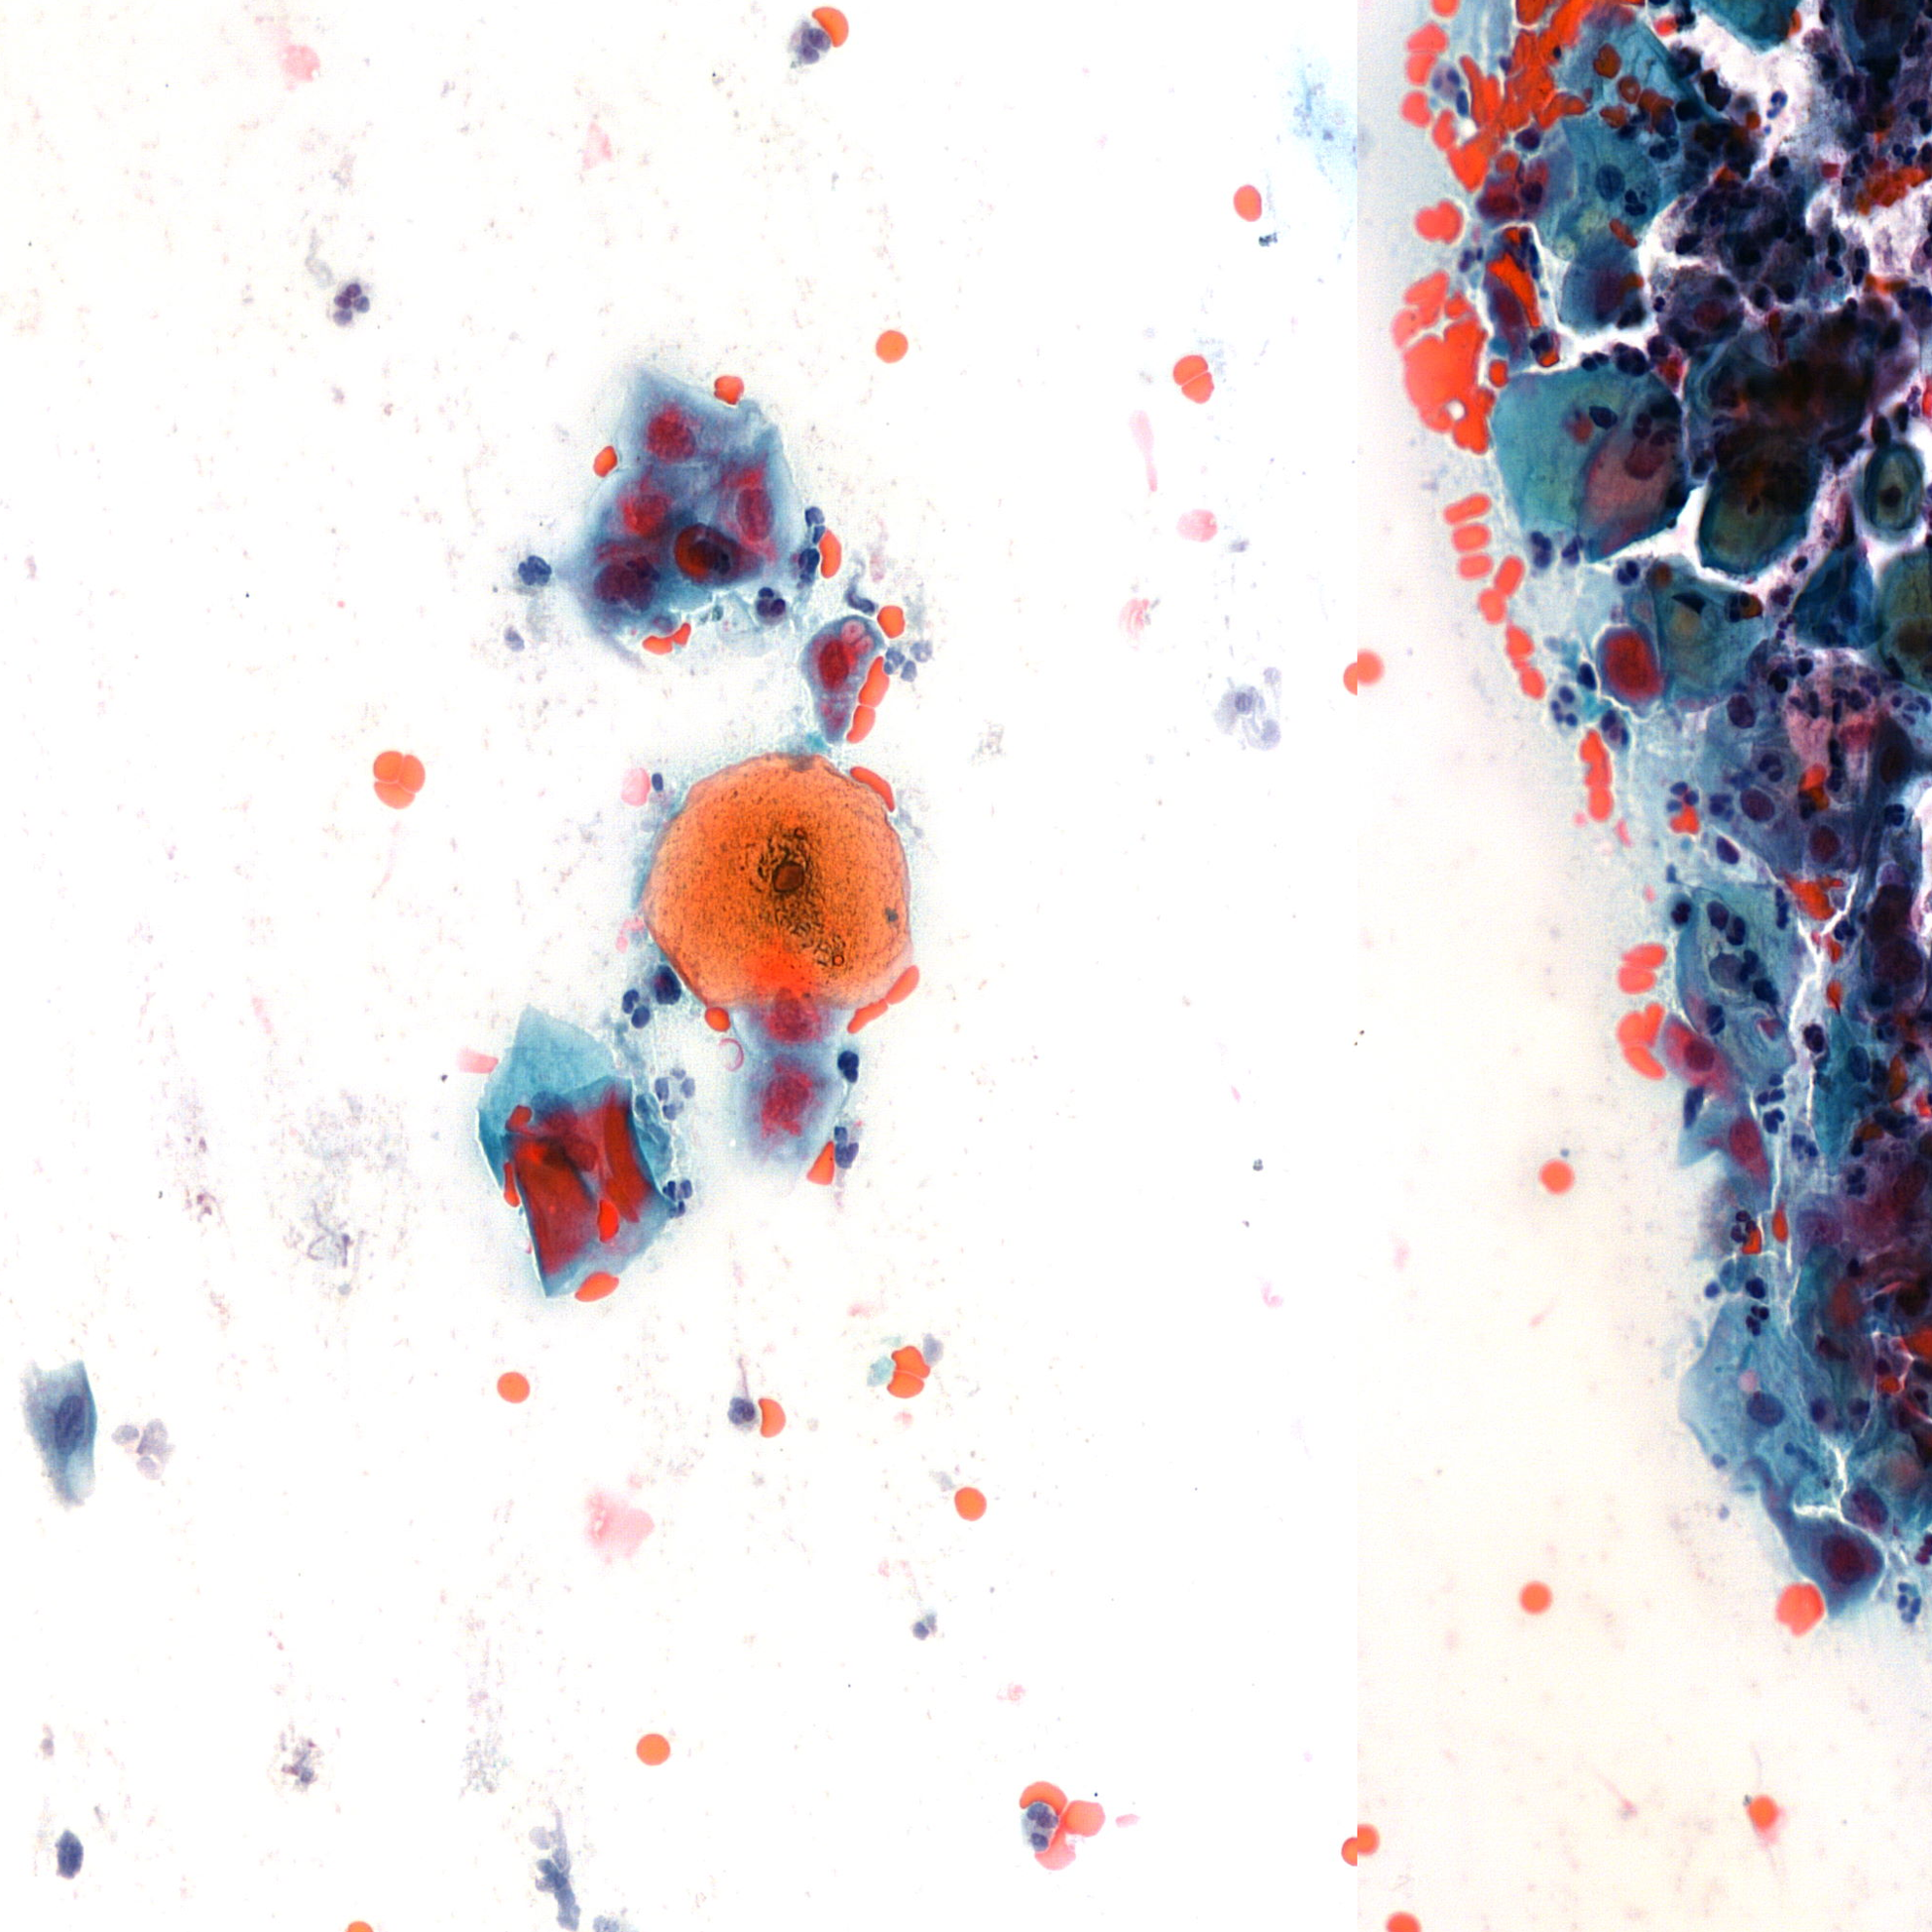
Conventional Pap smear, Papanicolaou stain, scanned with a 20x objective.
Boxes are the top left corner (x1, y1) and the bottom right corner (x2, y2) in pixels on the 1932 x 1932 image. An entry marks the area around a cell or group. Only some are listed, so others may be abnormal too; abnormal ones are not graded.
Abnormal epithelial cells: x1=568, y1=396, x2=786, y2=613; x1=462, y1=469, x2=722, y2=723
No epithelial abnormality (NILM): x1=546, y1=678, x2=1016, y2=1112; x1=1571, y1=806, x2=1913, y2=1249; x1=388, y1=917, x2=742, y2=1339